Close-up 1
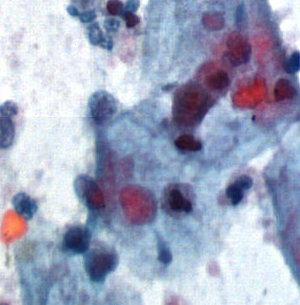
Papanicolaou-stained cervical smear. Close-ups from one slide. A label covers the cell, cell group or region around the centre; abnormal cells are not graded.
Interpretation: not suitable for evaluation.
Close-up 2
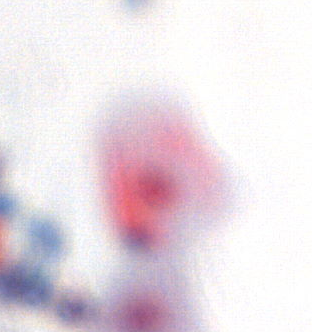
Not suitable for evaluation.
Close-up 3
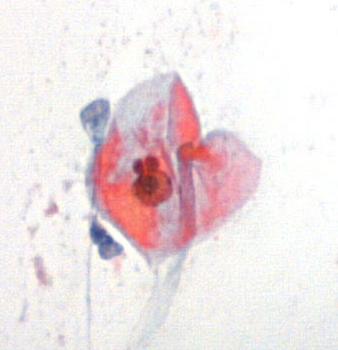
Interpretation: not suitable for evaluation.
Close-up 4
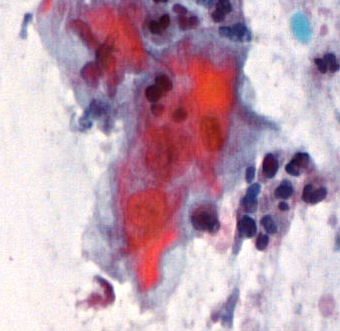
Seen here: abnormal epithelial cells.
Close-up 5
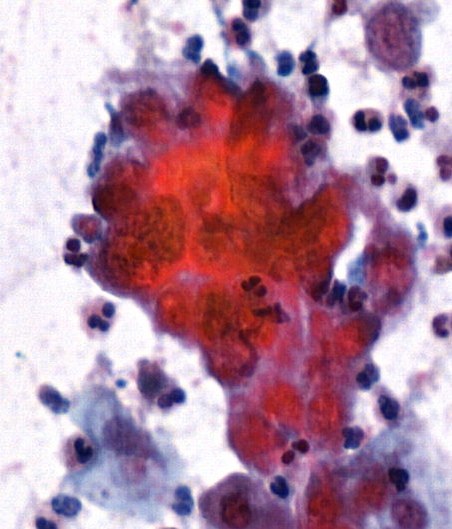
Classified as abnormal epithelial cells.
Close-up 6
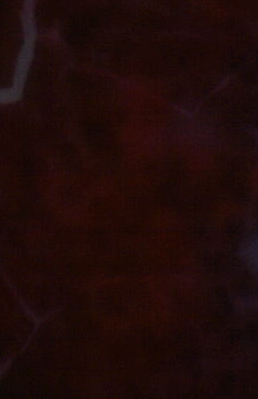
Classified as not suitable for evaluation.